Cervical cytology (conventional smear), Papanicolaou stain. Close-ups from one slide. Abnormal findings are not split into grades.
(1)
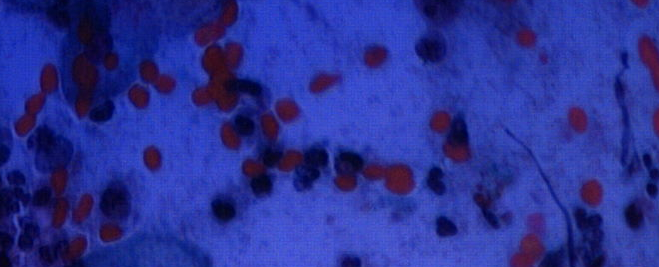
Read as unsuitable for assessment.
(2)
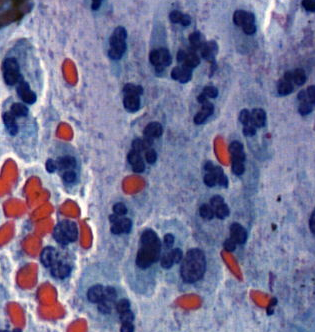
Unsuitable for assessment.
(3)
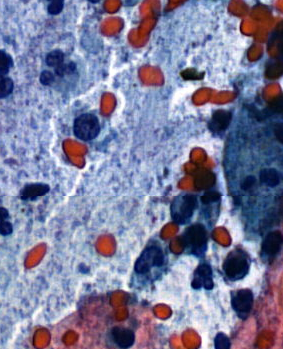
Classified as unsuitable for assessment.
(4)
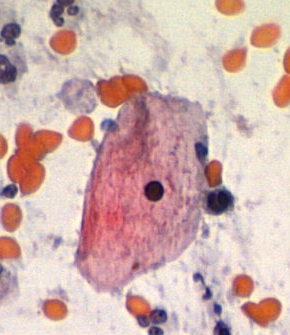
Seen here: normal, NILM.
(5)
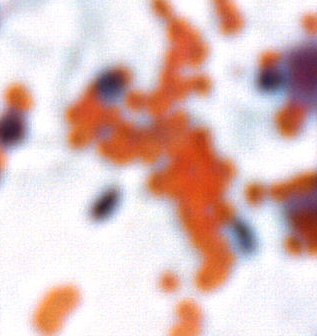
Interpretation: unsuitable for assessment.
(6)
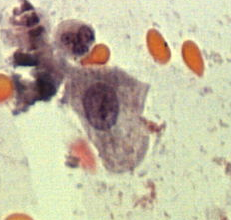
Interpretation: epithelial cell abnormality.